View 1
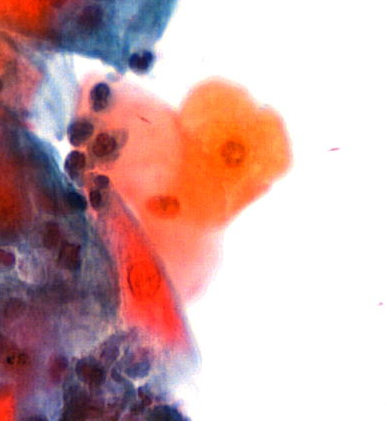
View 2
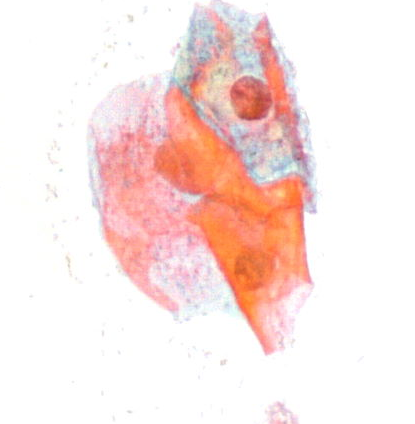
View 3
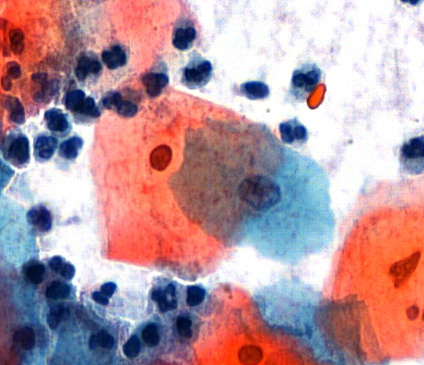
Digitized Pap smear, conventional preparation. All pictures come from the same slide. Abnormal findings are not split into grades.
View 1: normal cells (NILM)
View 2: epithelial cell abnormality
View 3: normal cells (NILM)